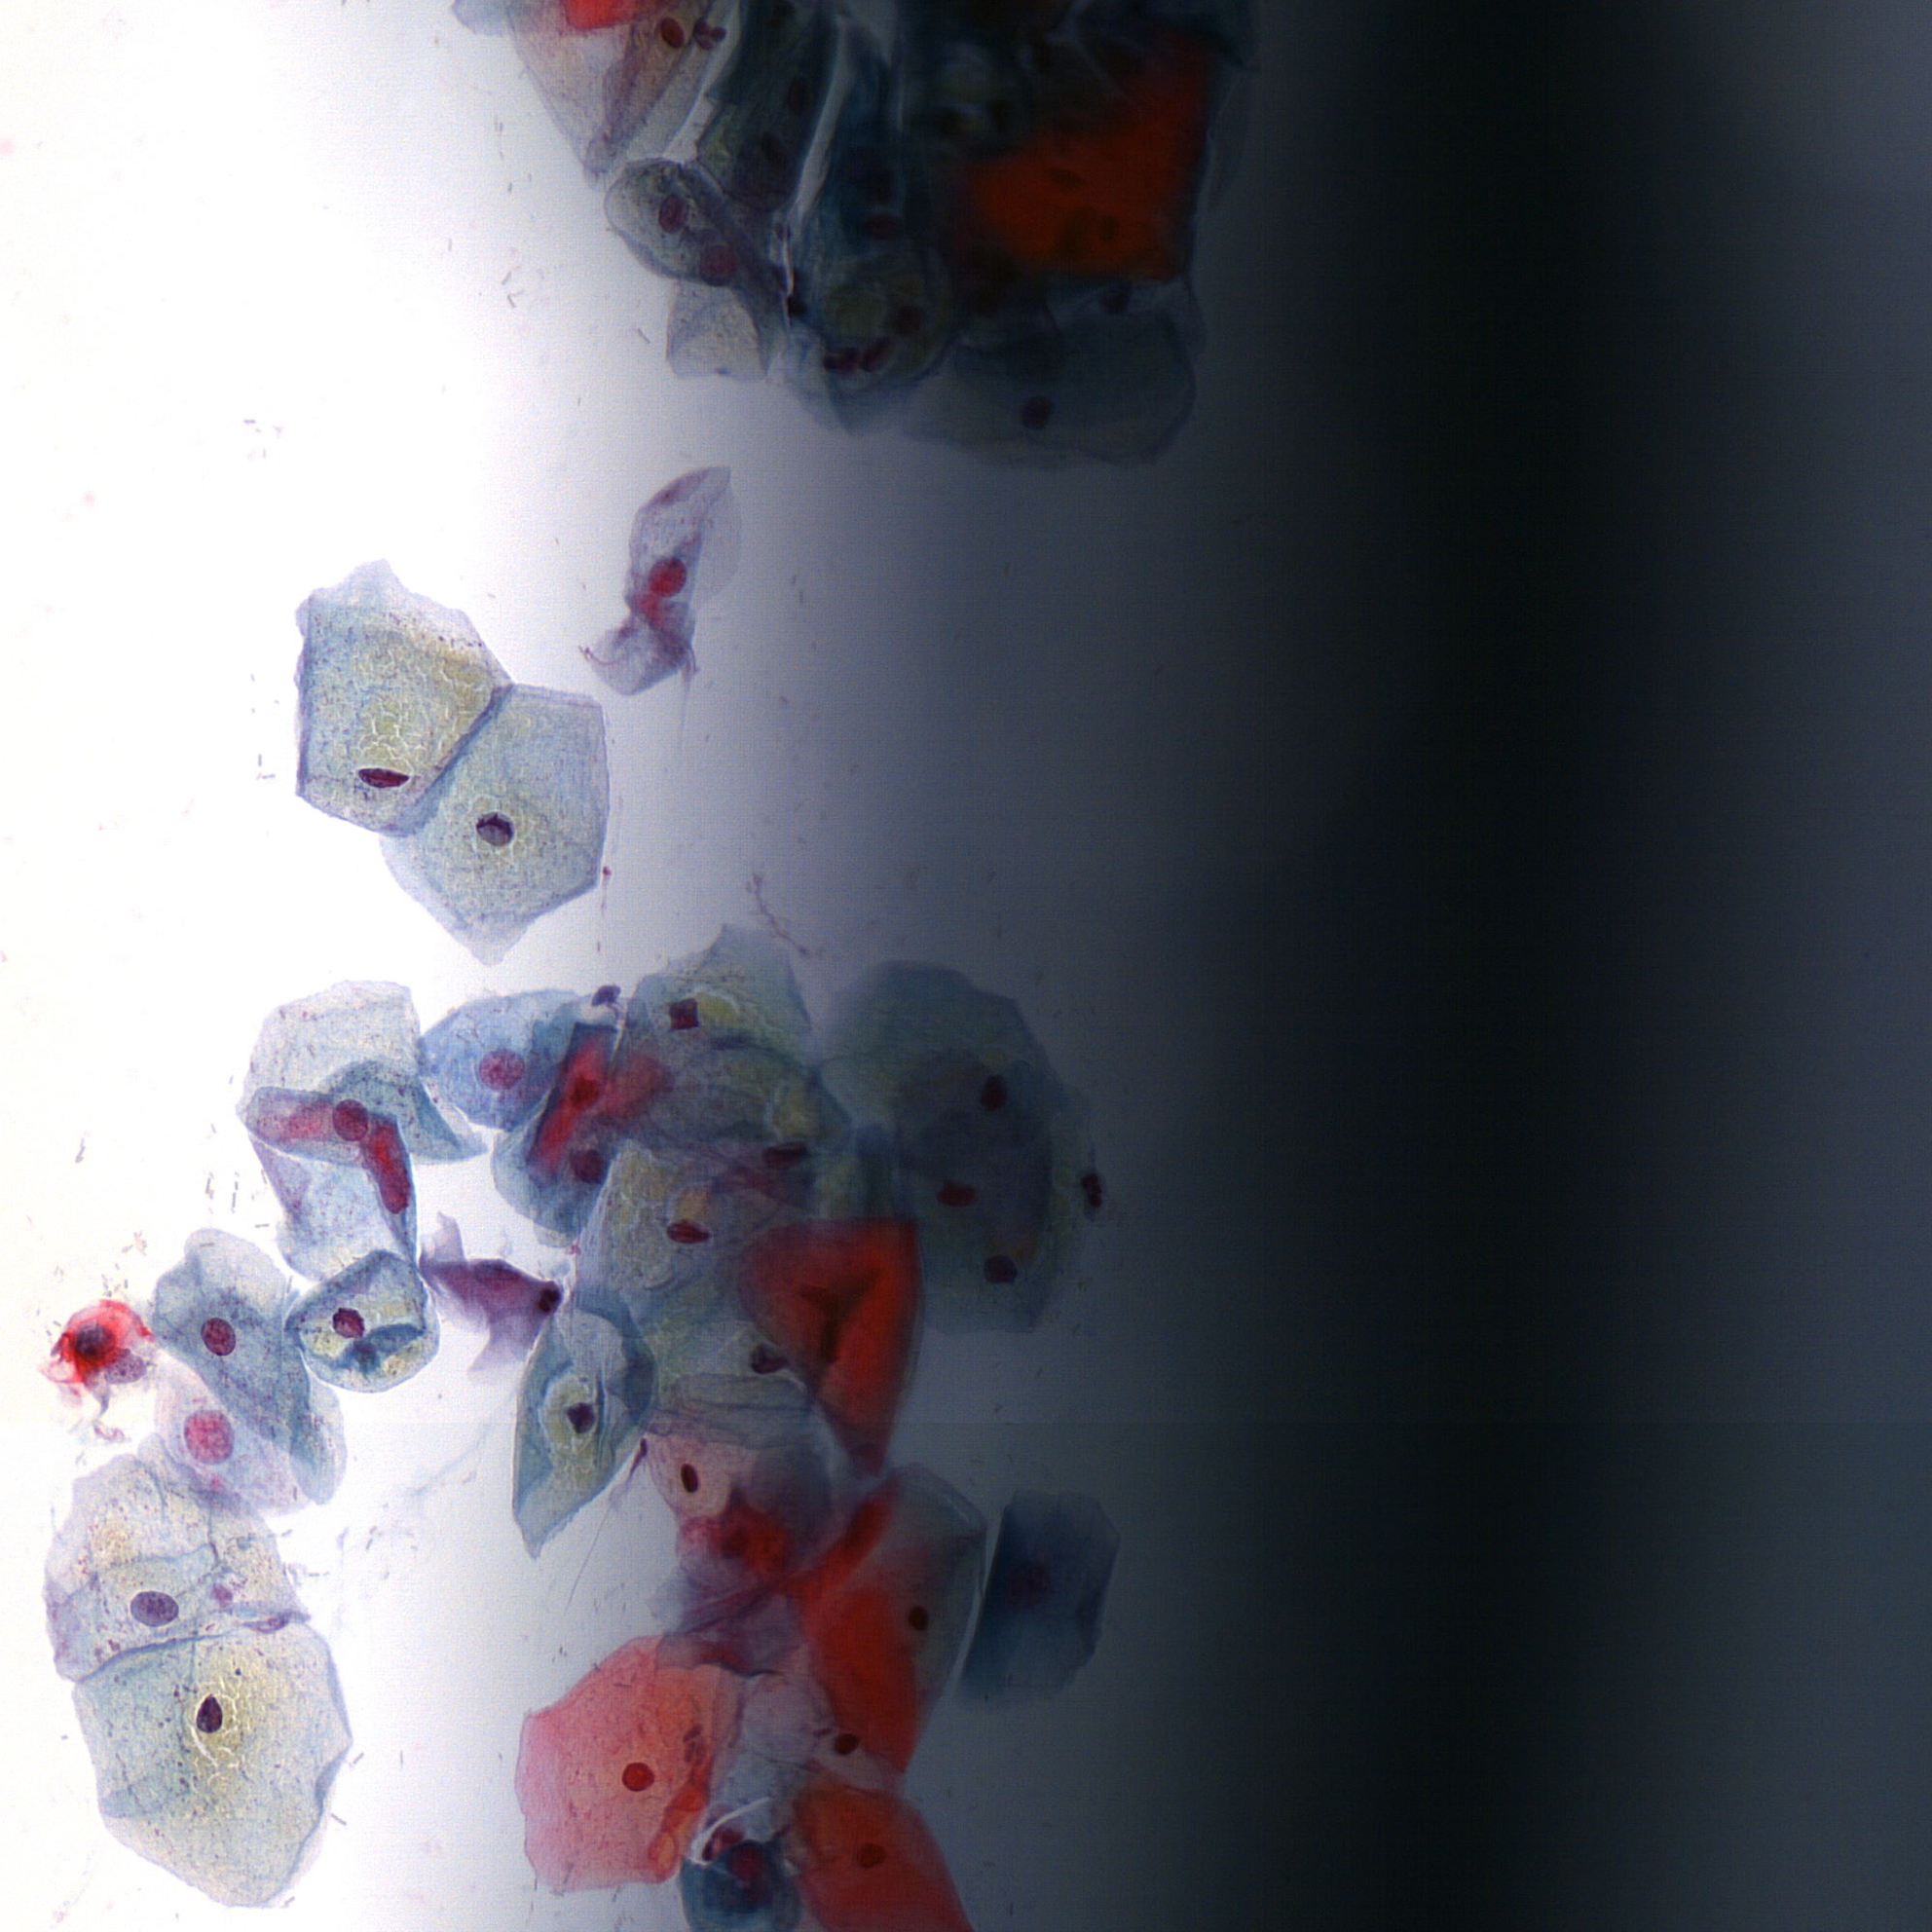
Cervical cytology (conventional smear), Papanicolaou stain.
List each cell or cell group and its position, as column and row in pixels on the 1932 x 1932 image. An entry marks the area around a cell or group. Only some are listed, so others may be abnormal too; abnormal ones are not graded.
1. Not suitable for evaluation: column 858, row 1314
2. Normal cells (NILM): column 849, row 1632
3. Normal cells (NILM): column 637, row 1751
4. Normal cells (NILM): column 911, row 1872